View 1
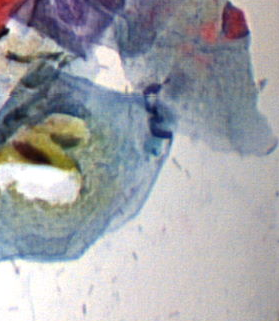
Papanicolaou-stained cervical smear.
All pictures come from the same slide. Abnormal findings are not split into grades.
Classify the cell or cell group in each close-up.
Seen here: not interpretable.
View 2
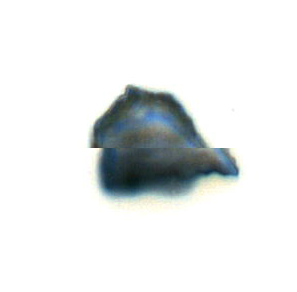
Seen here: not interpretable.
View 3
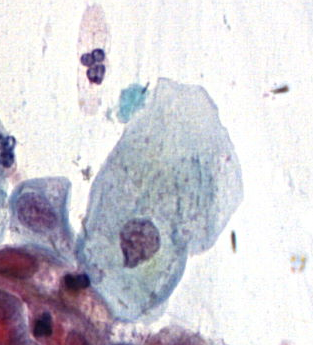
Classified as epithelial cell abnormality.
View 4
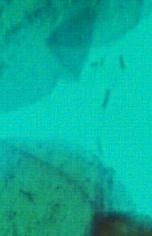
Seen here: not interpretable.
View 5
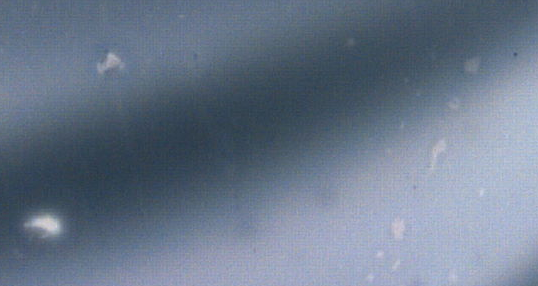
Interpretation: not interpretable.
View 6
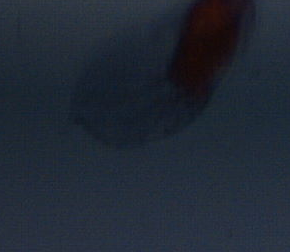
Seen here: not interpretable.